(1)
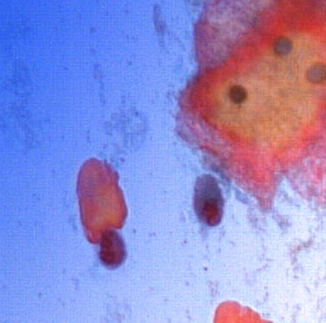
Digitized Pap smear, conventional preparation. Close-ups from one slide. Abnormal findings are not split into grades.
Read as not interpretable.
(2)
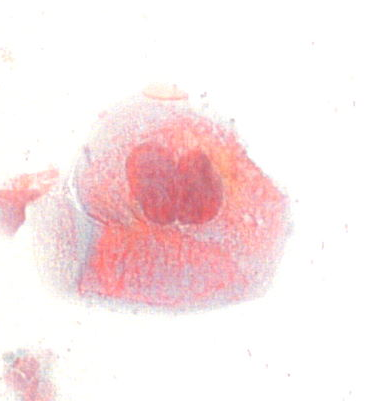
Seen here: abnormal epithelial cells.
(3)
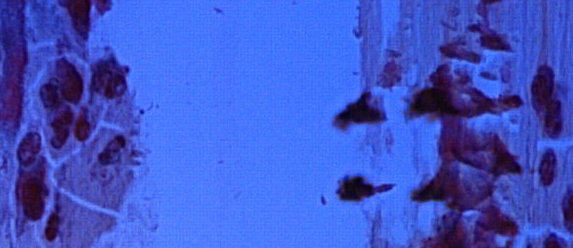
Interpretation: not interpretable.